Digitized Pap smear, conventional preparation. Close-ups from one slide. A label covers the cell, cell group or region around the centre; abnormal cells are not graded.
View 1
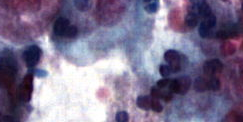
Screening result: unsuitable for assessment
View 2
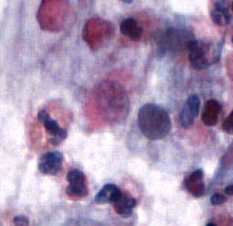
Screening result: unsuitable for assessment
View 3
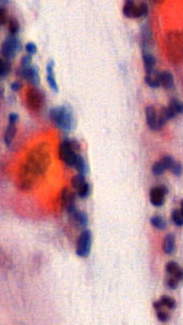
Screening result: unsuitable for assessment